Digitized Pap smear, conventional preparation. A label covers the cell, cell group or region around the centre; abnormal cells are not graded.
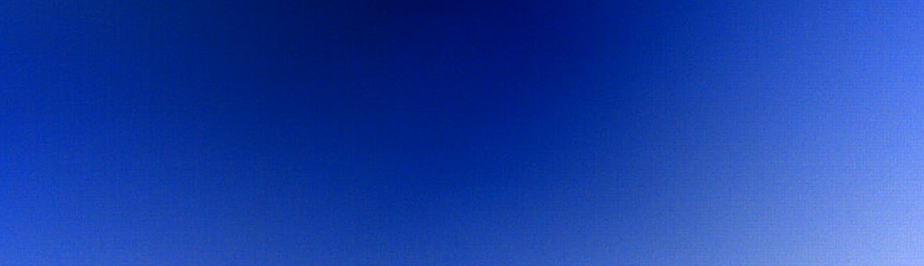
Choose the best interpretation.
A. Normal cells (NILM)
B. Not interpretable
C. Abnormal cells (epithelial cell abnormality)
B. Not interpretable